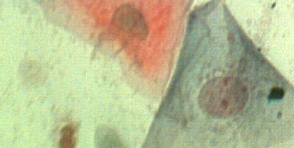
Conventional Pap smear, Papanicolaou stain, scanned with a 20x objective.
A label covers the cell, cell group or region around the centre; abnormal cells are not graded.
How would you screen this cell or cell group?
Seen here: no epithelial abnormality (NILM).